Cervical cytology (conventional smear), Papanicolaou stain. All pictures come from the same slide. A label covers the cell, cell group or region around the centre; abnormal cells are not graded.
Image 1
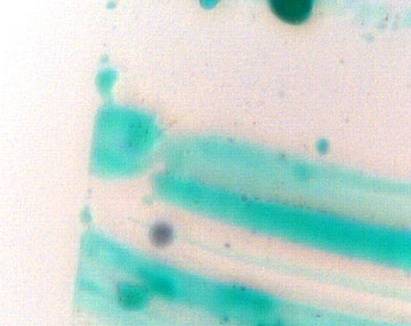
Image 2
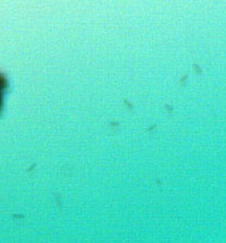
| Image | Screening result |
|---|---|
| 1 | not suitable for evaluation |
| 2 | not suitable for evaluation |